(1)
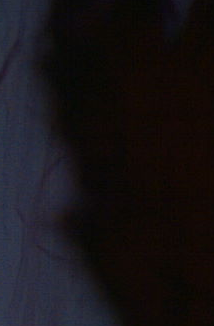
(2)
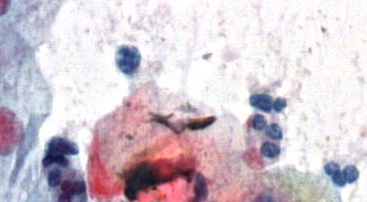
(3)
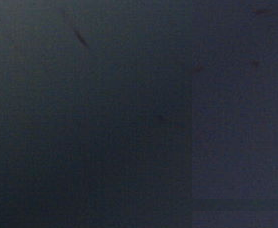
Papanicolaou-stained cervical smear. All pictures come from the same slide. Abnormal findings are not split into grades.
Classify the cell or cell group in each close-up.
Image 1: not interpretable
Image 2: not interpretable
Image 3: not interpretable